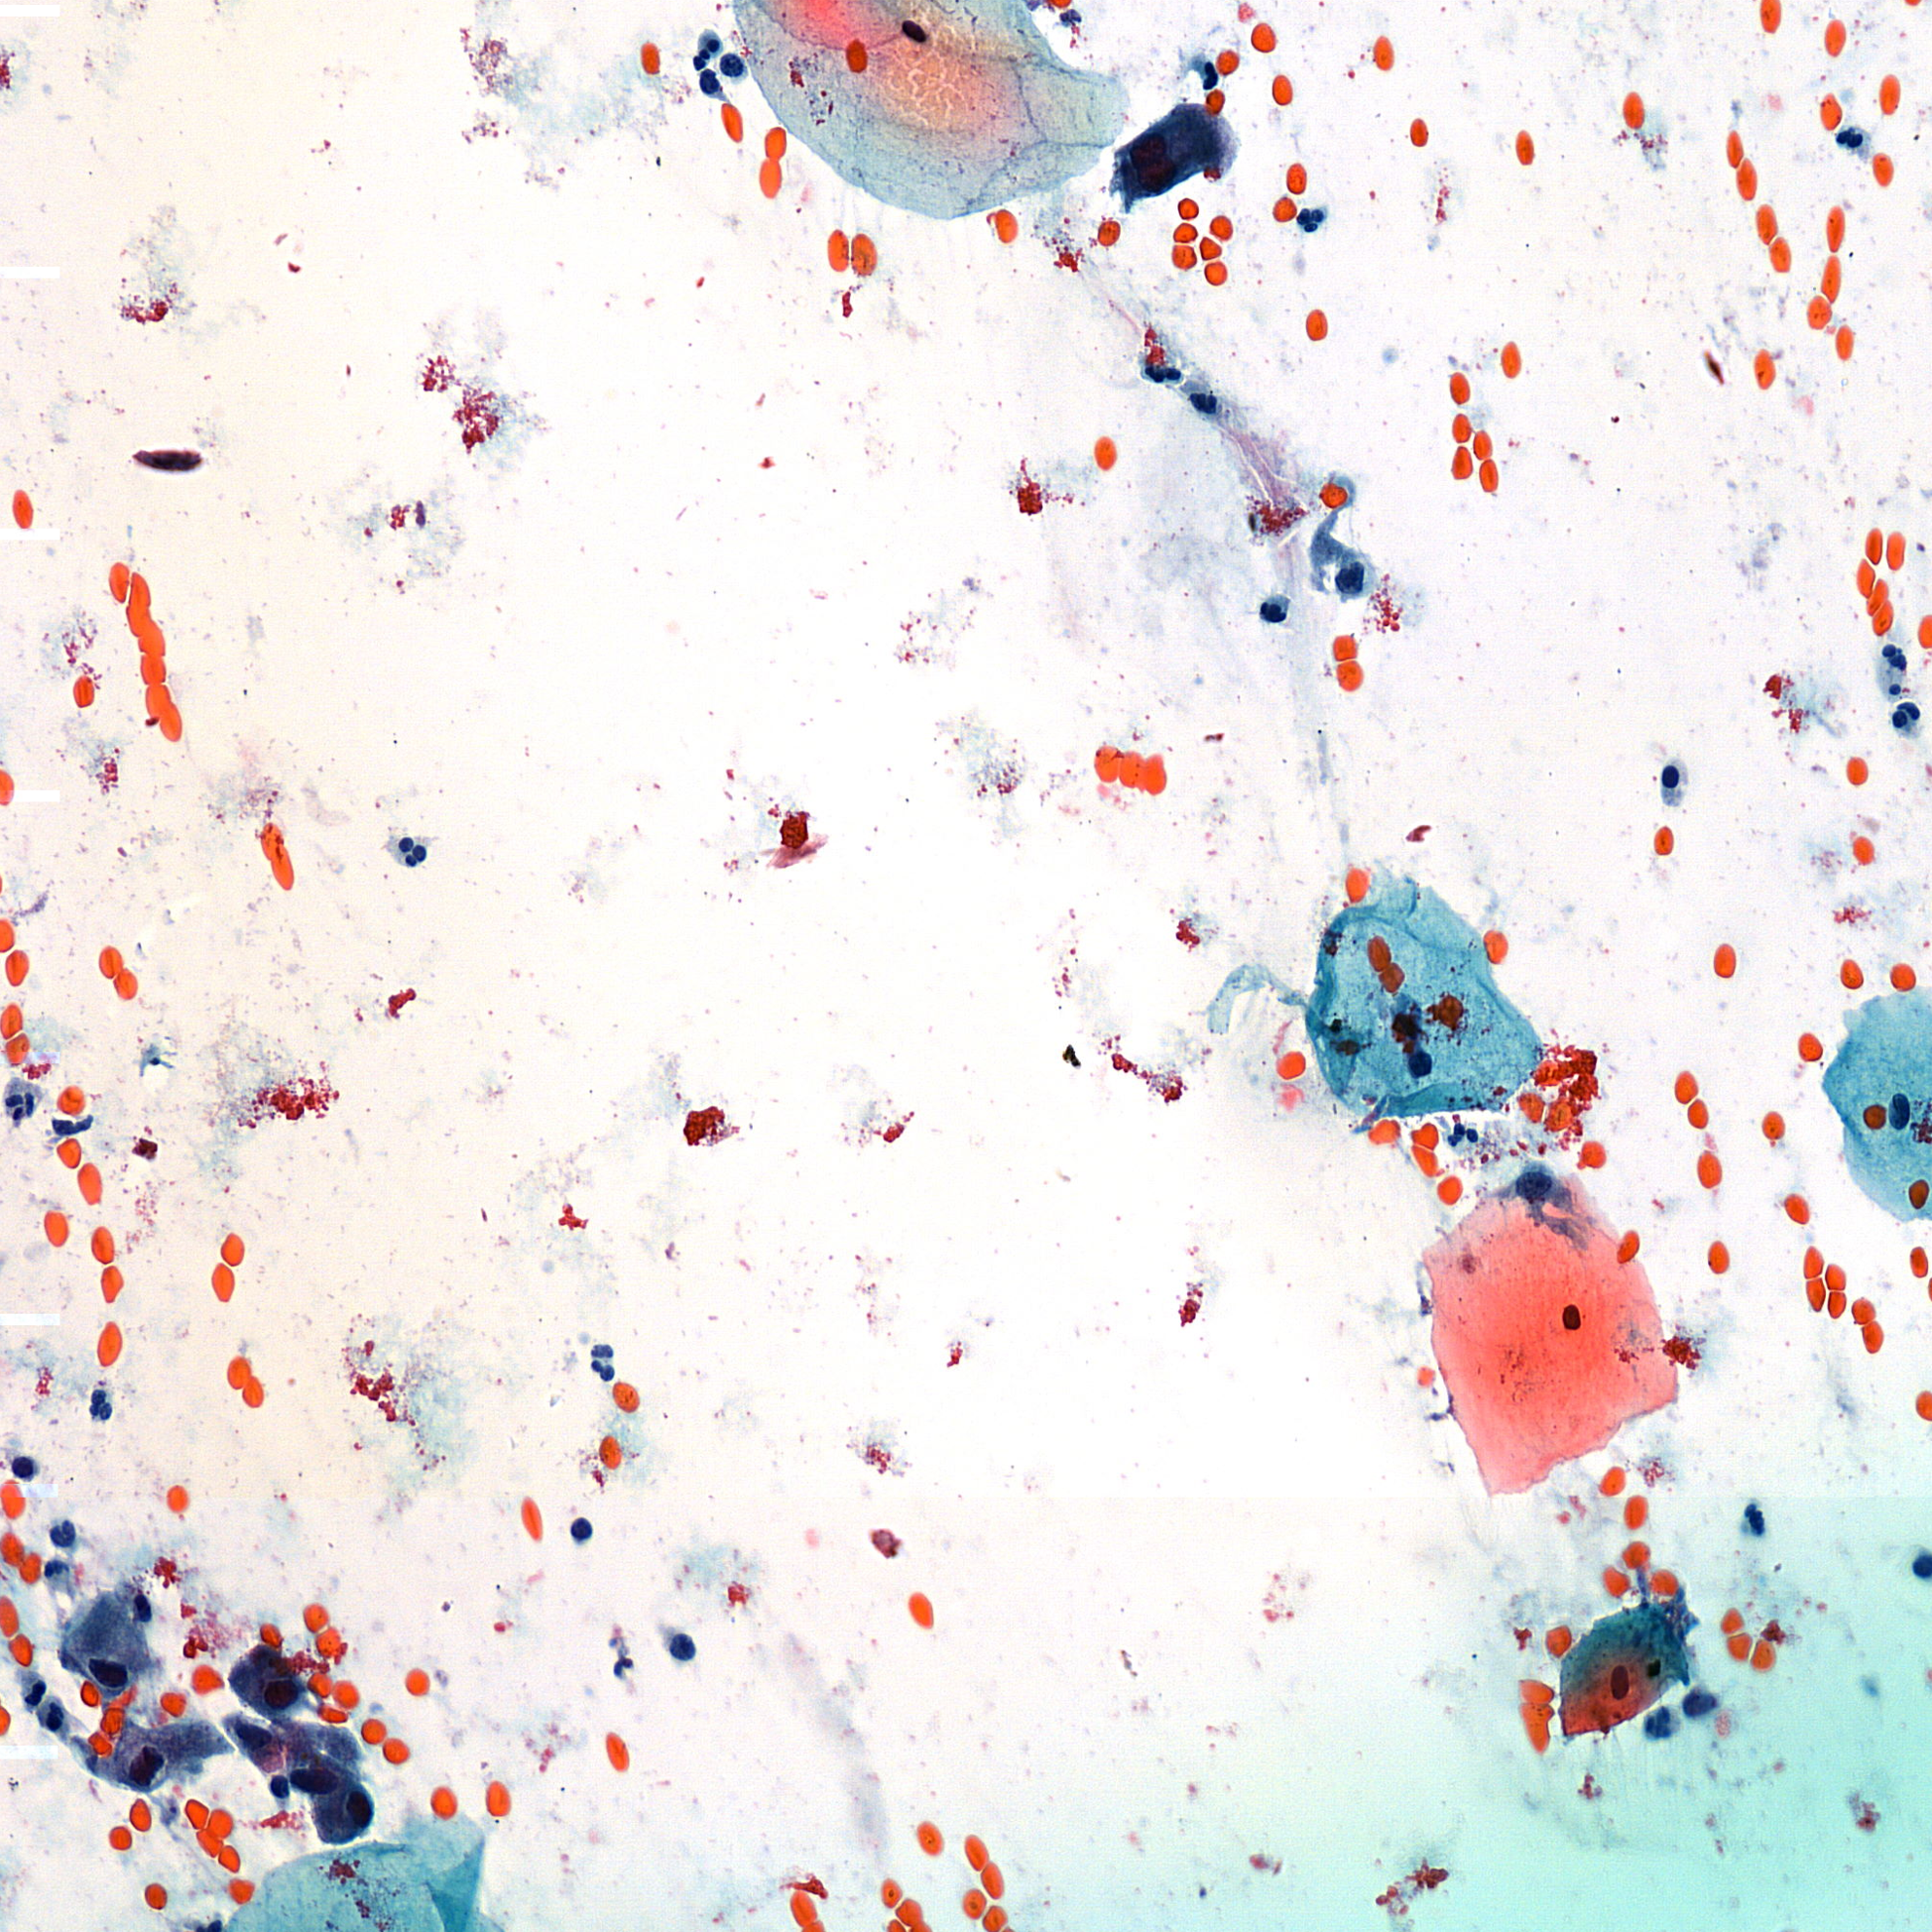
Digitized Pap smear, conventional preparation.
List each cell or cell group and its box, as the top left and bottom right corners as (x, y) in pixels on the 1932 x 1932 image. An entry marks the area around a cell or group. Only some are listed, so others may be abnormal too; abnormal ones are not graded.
Abnormal epithelial cells: (0, 1357), (131, 1758); (0, 1511), (259, 1786)
Normal cells (NILM): (1734, 899), (1932, 1300)
Unsuitable for assessment: (0, 815), (133, 1179)